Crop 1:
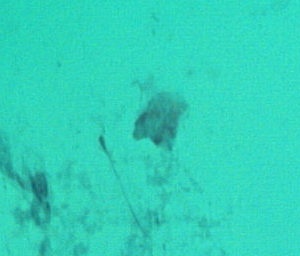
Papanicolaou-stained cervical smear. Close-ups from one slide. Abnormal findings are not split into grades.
Not interpretable.
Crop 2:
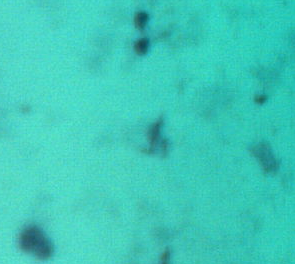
Classified as not interpretable.